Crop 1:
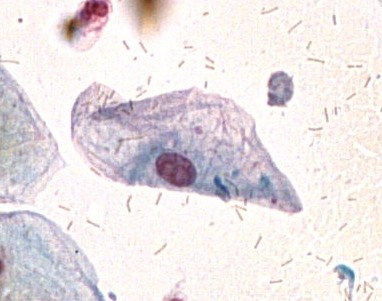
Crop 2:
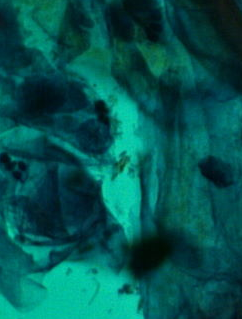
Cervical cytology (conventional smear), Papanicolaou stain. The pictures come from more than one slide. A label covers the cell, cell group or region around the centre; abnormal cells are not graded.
Crop 1: normal cells (NILM)
Crop 2: unsuitable for assessment